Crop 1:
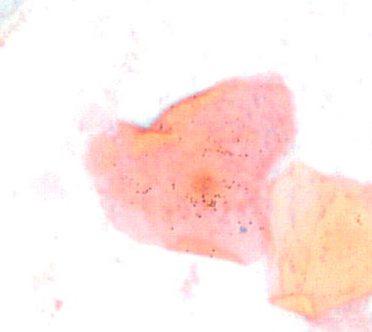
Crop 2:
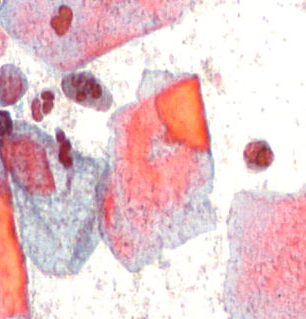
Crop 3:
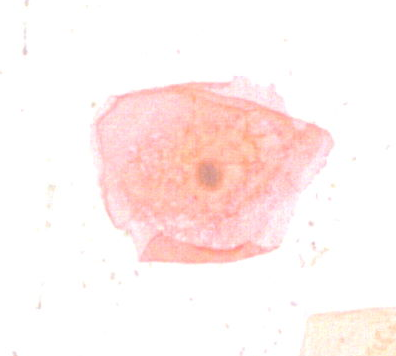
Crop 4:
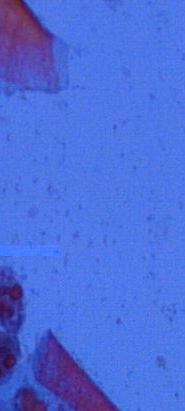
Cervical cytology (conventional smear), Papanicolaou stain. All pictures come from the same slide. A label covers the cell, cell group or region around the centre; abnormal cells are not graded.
Crop 1: not interpretable
Crop 2: not interpretable
Crop 3: negative for intraepithelial lesion or malignancy (NILM)
Crop 4: not interpretable